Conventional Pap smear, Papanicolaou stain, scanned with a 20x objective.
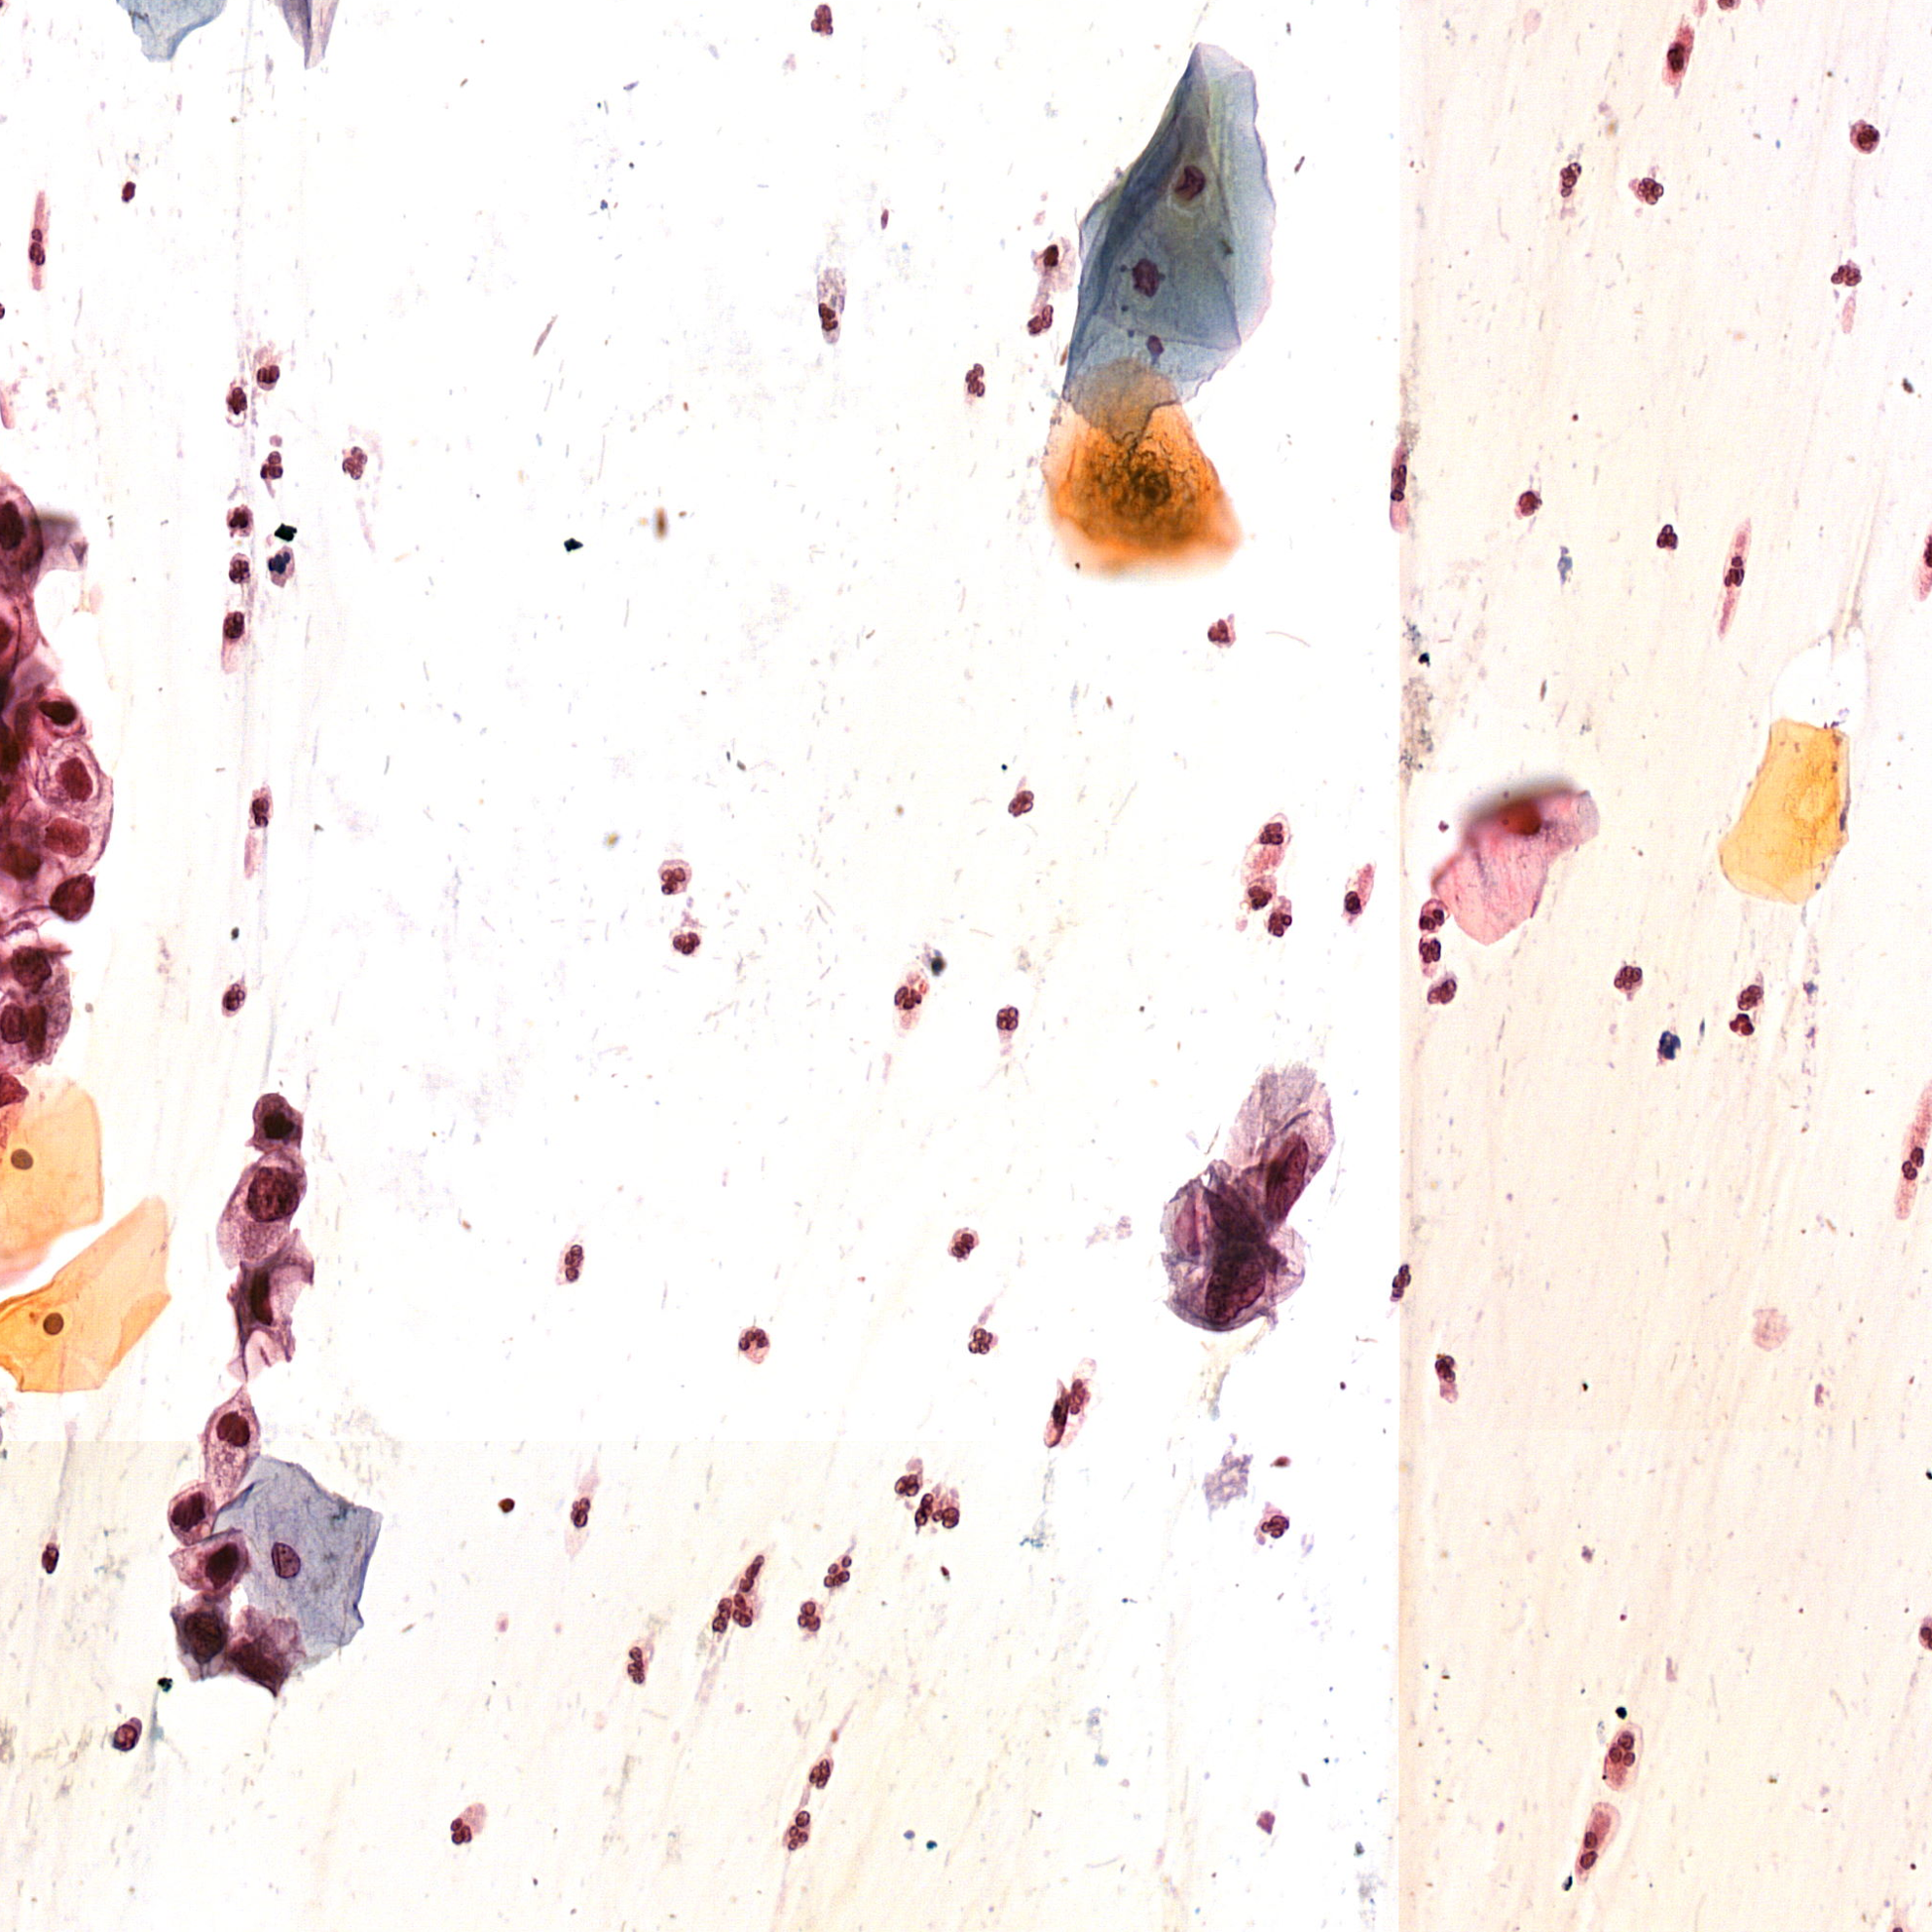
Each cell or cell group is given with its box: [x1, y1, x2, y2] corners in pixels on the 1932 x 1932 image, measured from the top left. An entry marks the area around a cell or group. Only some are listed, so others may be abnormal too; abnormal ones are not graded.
Normal cells (NILM) at [1354, 690, 1684, 1020]
Abnormal cells (epithelial cell abnormality) at [0, 897, 145, 1107]
Abnormal cells (epithelial cell abnormality) at [1076, 1008, 1413, 1417]